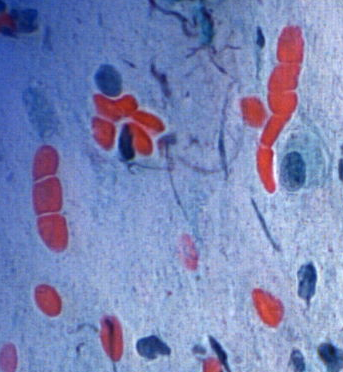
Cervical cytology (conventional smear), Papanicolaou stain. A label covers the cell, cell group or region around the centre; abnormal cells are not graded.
Read as not suitable for evaluation.